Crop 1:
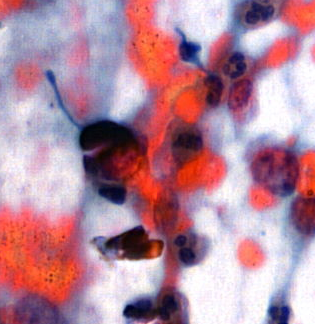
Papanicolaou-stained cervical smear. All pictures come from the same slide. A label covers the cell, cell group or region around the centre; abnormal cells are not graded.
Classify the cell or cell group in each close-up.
Seen here: abnormal epithelial cells.
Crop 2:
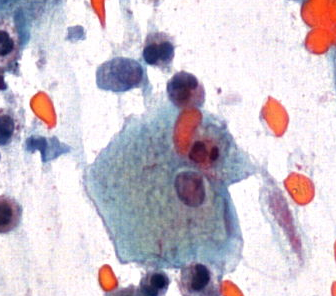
Classified as normal cells (NILM).
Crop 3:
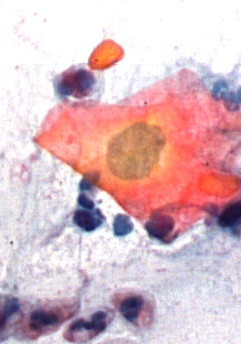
Classified as abnormal epithelial cells.
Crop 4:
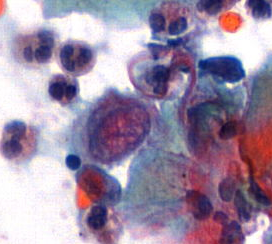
Abnormal epithelial cells.
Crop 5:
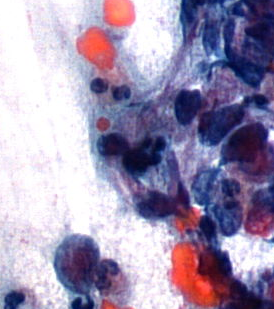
Classified as abnormal epithelial cells.
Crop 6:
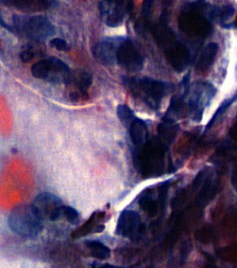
Classified as abnormal epithelial cells.
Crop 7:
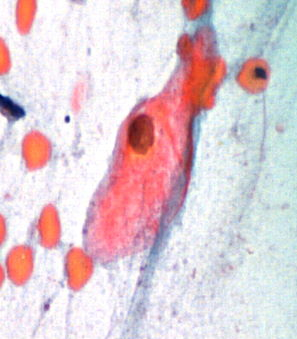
Interpretation: abnormal epithelial cells.
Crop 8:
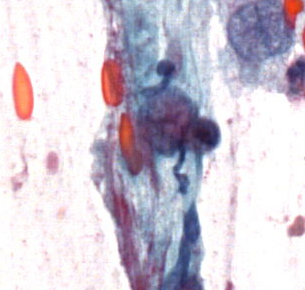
Seen here: abnormal epithelial cells.